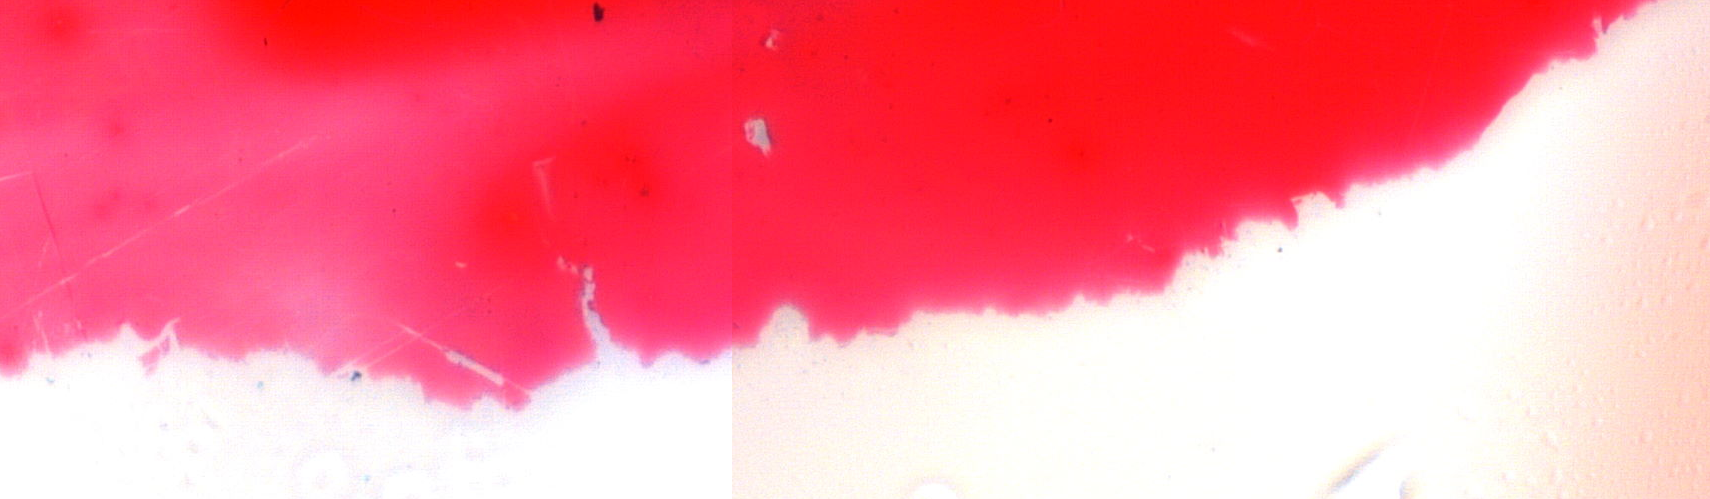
Digitized Pap smear, conventional preparation.
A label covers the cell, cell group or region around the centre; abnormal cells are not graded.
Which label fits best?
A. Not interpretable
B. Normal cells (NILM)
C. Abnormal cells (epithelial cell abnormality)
A. Not interpretable